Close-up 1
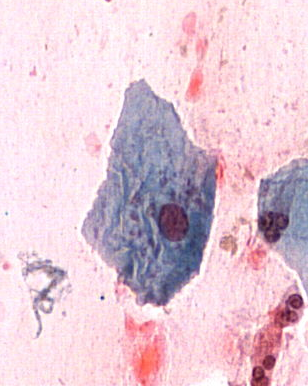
Cervical cytology (conventional smear), Papanicolaou stain.
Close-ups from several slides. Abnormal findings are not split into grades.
Screening result: negative for intraepithelial lesion or malignancy (NILM)
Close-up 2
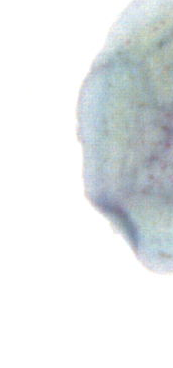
Screening result: not suitable for evaluation
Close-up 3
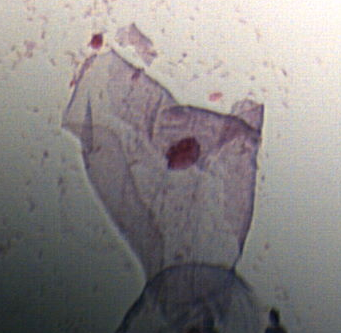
Screening result: negative for intraepithelial lesion or malignancy (NILM)